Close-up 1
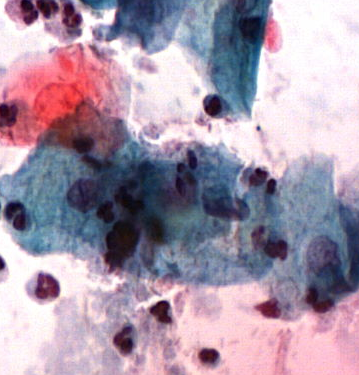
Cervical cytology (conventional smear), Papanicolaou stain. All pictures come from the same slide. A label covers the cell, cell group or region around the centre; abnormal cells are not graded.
Screening result: normal, NILM
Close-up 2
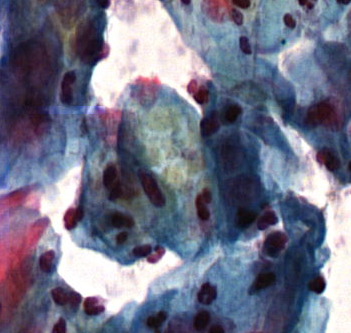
Screening result: normal, NILM
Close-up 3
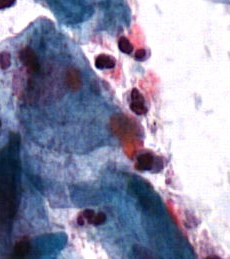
Screening result: normal, NILM
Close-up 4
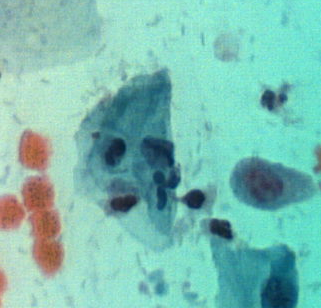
Screening result: normal, NILM
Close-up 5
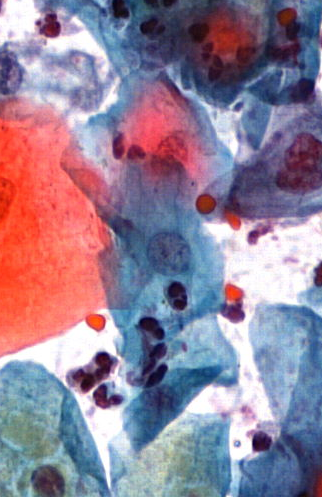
Screening result: abnormal epithelial cells
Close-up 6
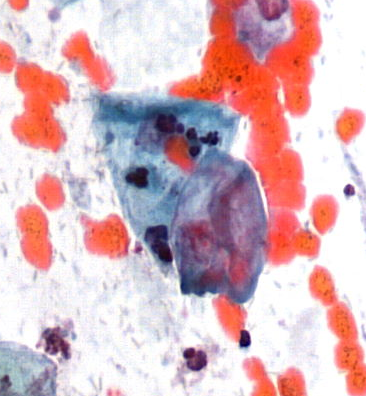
Screening result: unsuitable for assessment